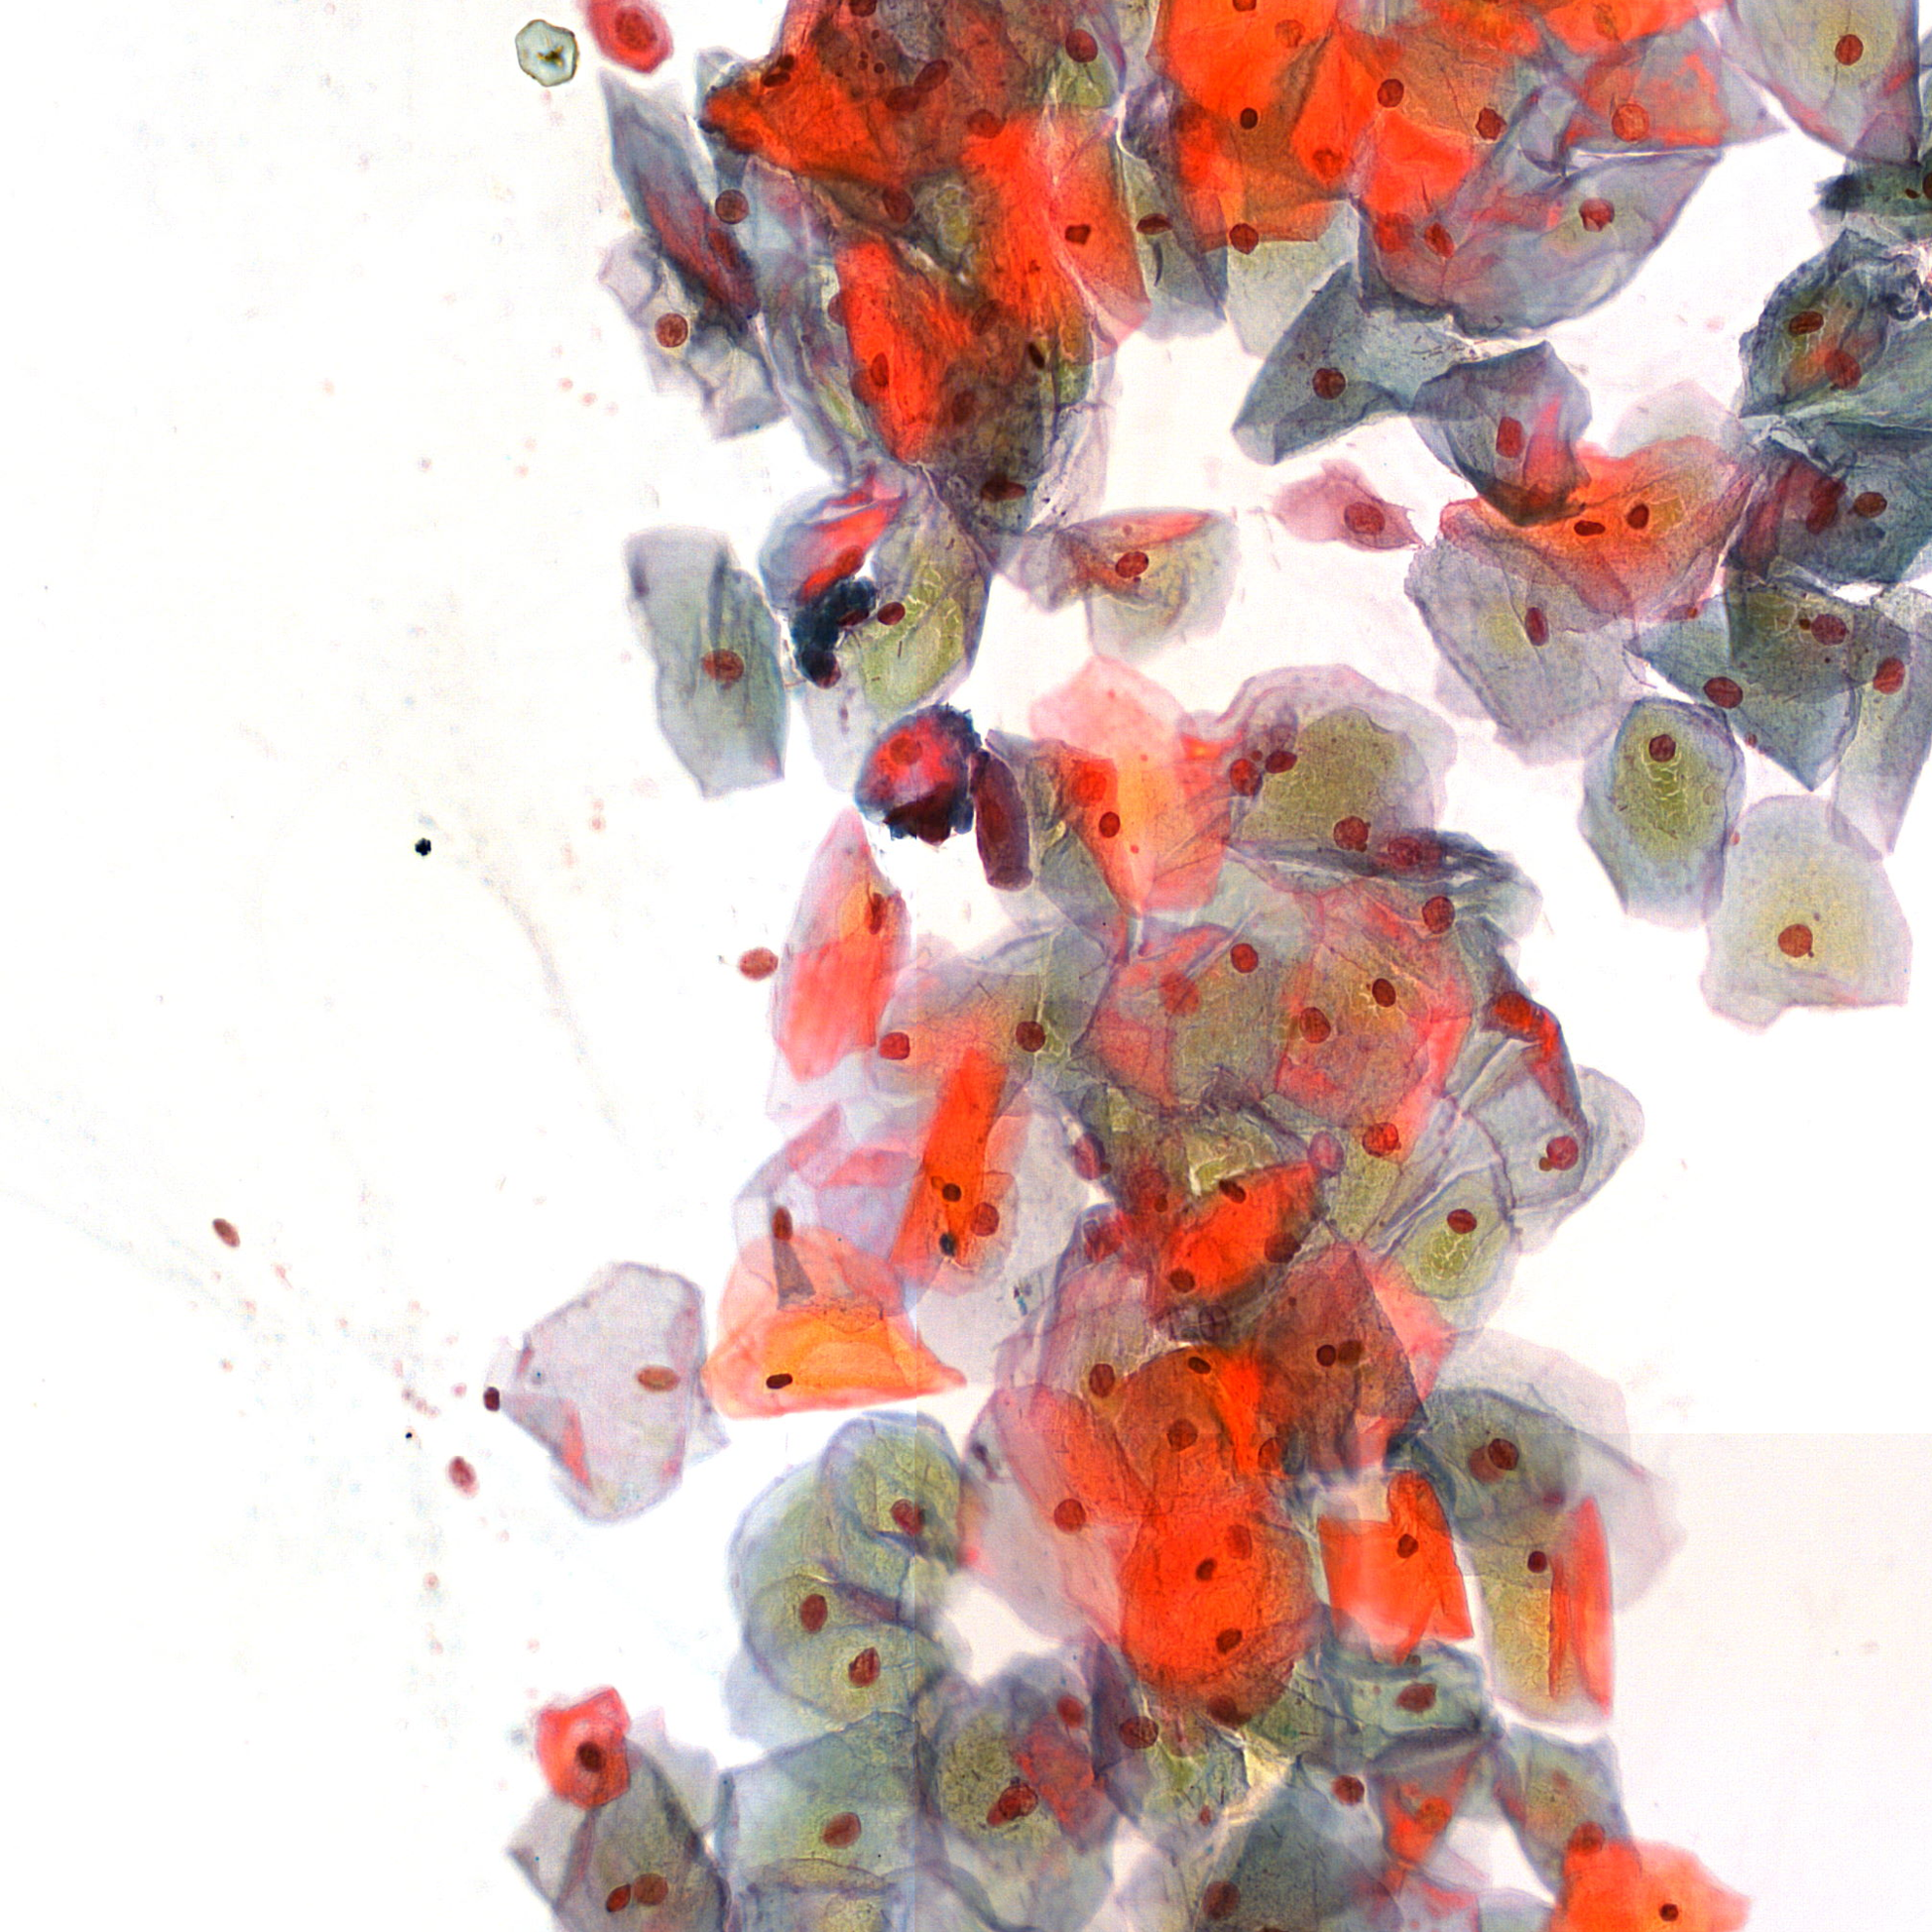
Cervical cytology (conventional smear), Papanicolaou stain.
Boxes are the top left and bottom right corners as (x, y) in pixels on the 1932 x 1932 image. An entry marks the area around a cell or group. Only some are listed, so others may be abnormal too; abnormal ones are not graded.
Epithelial cell abnormality: (490, 0), (778, 155)
Normal, NILM: (1230, 900), (1575, 1266)